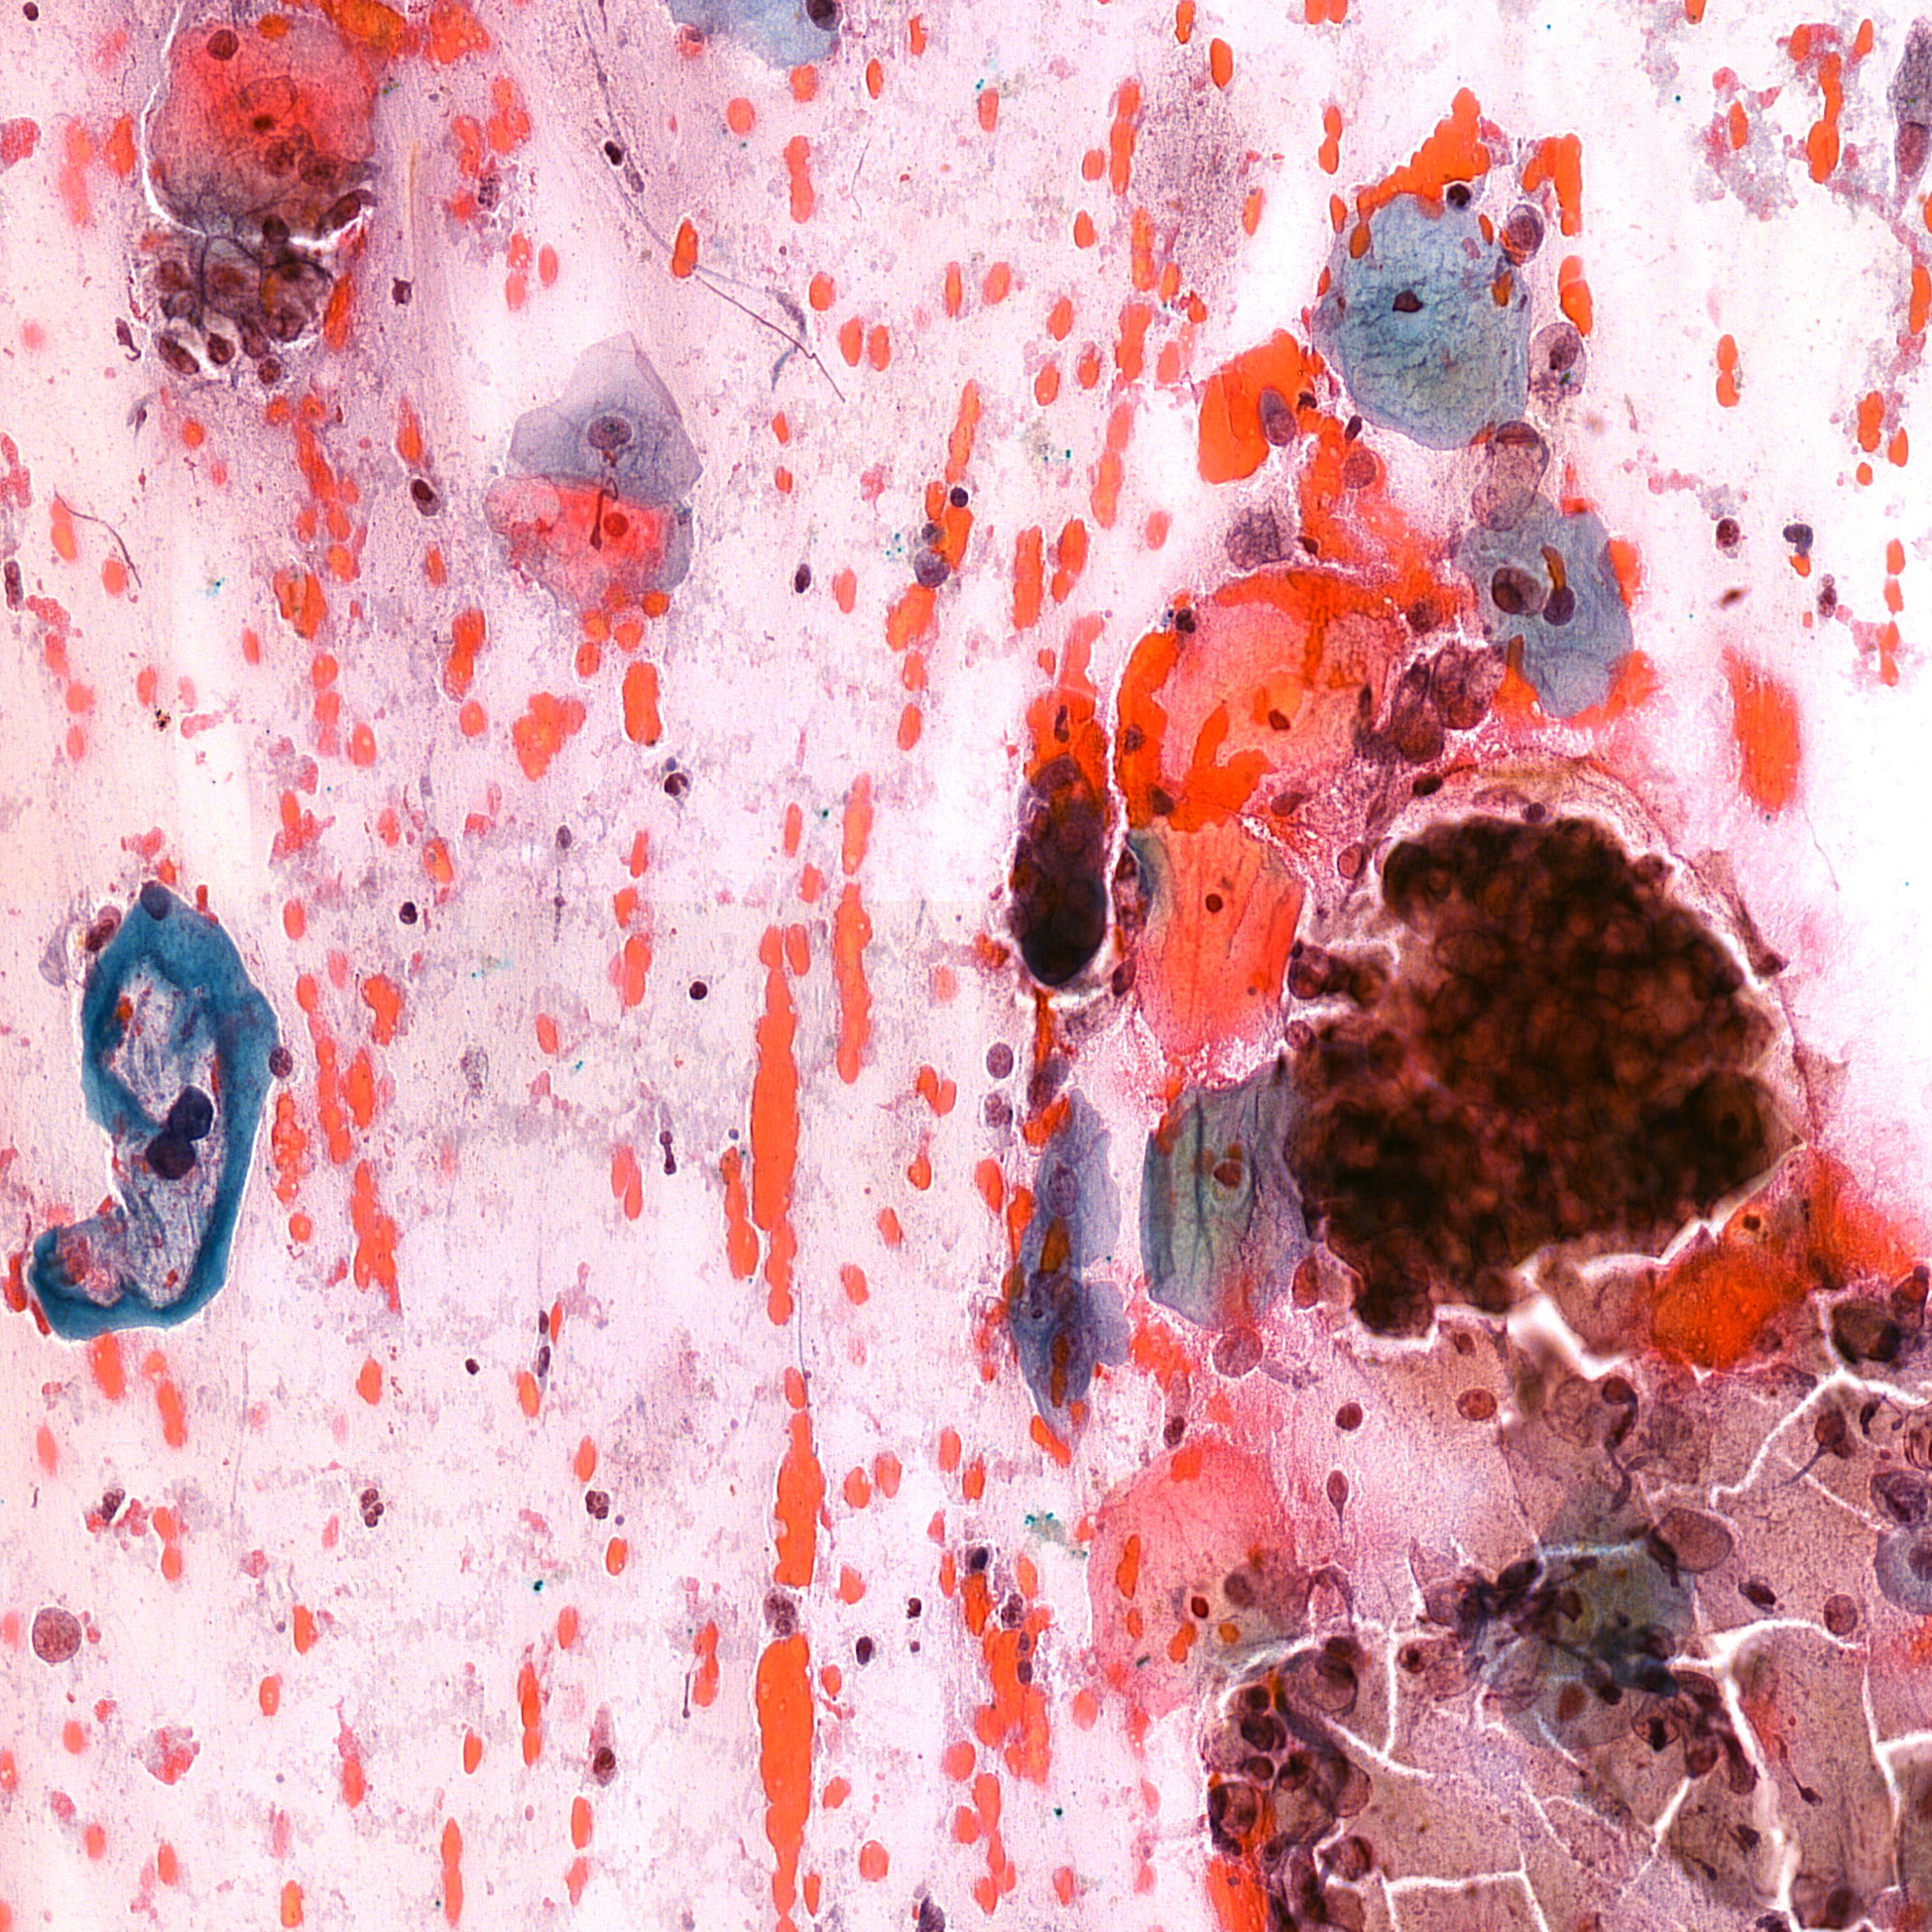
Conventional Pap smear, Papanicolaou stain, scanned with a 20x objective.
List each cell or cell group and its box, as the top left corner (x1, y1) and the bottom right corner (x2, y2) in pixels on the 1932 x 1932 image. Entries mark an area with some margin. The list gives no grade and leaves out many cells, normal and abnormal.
1. Normal cells (NILM): x1=422, y1=262, x2=786, y2=624
2. Abnormal cells (epithelial cell abnormality): x1=0, y1=806, x2=372, y2=1233
3. Unsuitable for assessment: x1=1055, y1=991, x2=1393, y2=1411